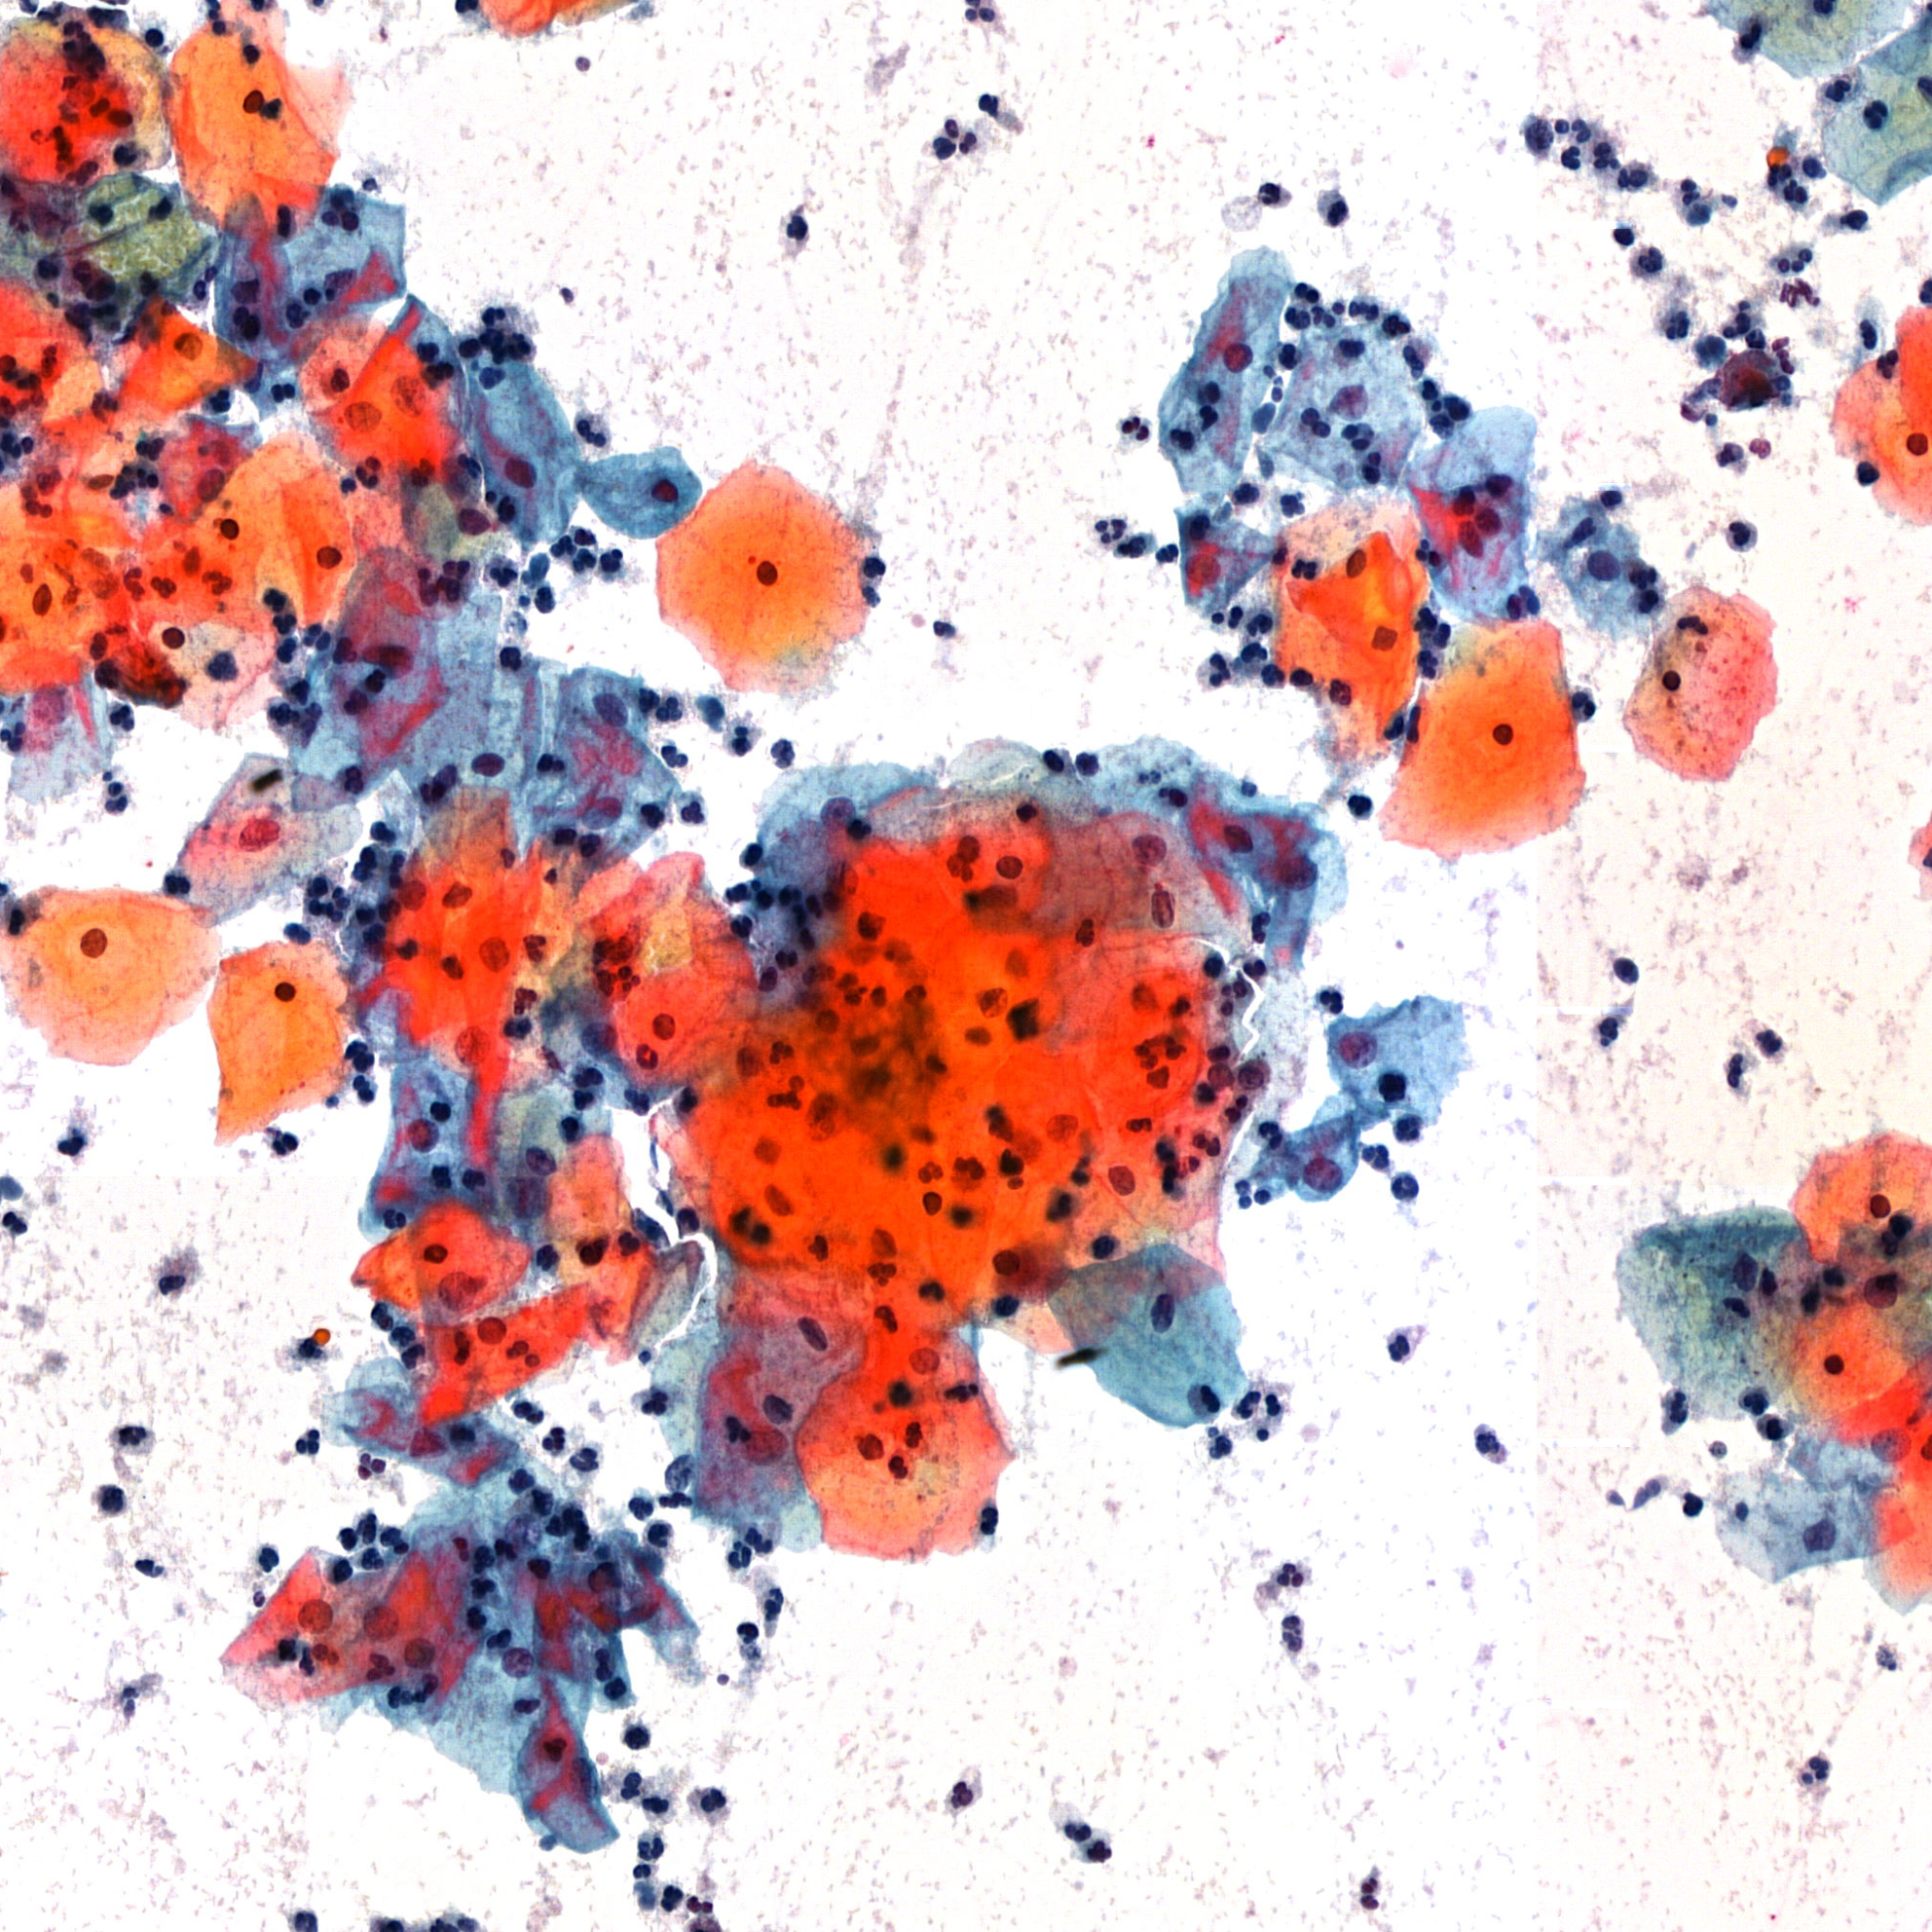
Papanicolaou-stained cervical smear.
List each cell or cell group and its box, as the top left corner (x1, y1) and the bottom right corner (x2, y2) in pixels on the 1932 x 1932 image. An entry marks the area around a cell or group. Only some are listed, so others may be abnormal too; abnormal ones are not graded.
1. Normal cells (NILM): x1=1326, y1=320, x2=1629, y2=683
2. Epithelial cell abnormality: x1=1234, y1=906, x2=1559, y2=1227